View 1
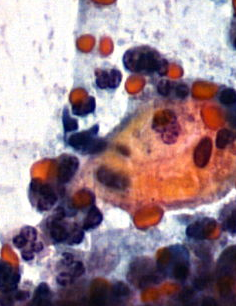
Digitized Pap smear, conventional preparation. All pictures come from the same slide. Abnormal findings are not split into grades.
Screening result: normal cells (NILM)
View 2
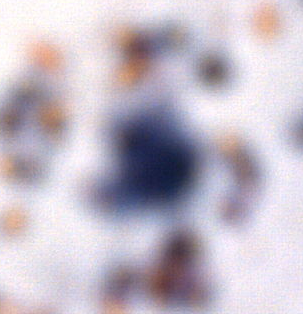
Screening result: not suitable for evaluation
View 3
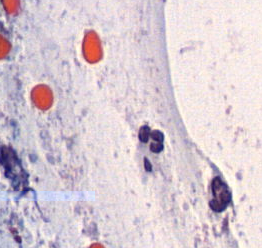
Screening result: not suitable for evaluation
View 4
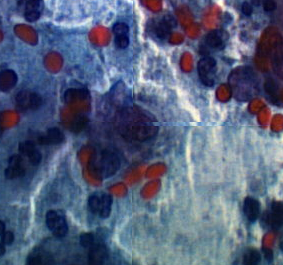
Screening result: not suitable for evaluation